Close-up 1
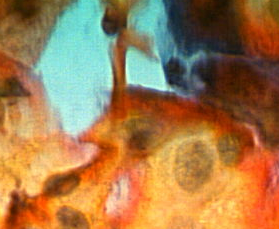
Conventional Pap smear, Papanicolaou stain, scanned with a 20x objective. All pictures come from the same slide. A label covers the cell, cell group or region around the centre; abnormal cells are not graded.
Screening result: abnormal epithelial cells
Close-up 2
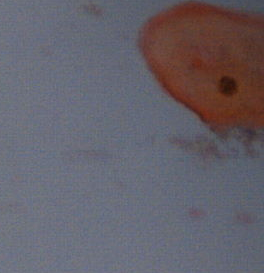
Screening result: negative for intraepithelial lesion or malignancy (NILM)
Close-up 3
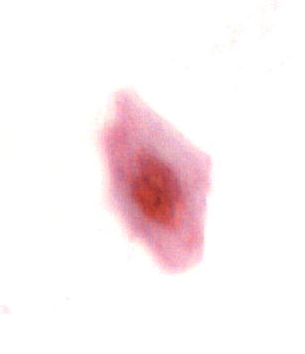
Screening result: abnormal epithelial cells
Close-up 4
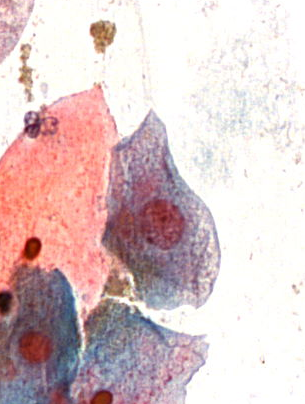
Screening result: abnormal epithelial cells
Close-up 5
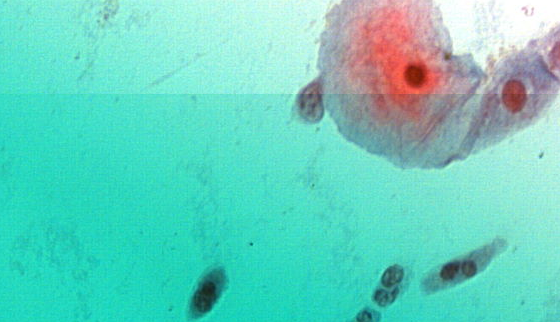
Screening result: negative for intraepithelial lesion or malignancy (NILM)
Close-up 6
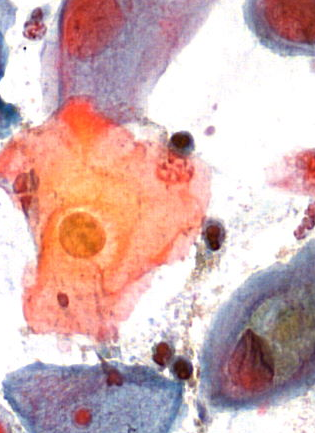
Screening result: abnormal epithelial cells
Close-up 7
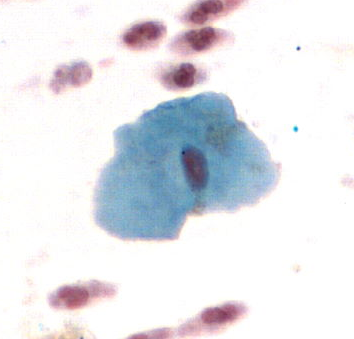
Screening result: negative for intraepithelial lesion or malignancy (NILM)
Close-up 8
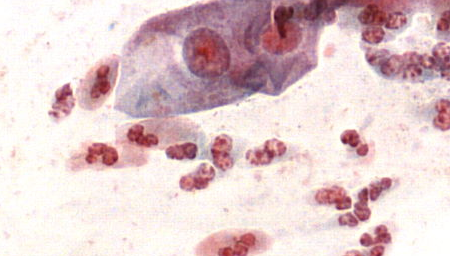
Screening result: abnormal epithelial cells